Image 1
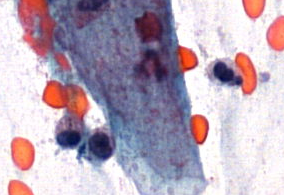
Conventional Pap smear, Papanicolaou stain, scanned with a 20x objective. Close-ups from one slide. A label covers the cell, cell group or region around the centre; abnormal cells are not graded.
No epithelial abnormality (NILM).
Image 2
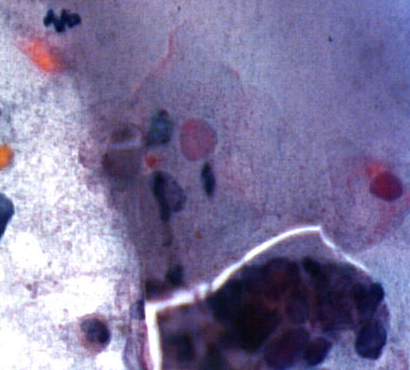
Read as abnormal cells (epithelial cell abnormality).
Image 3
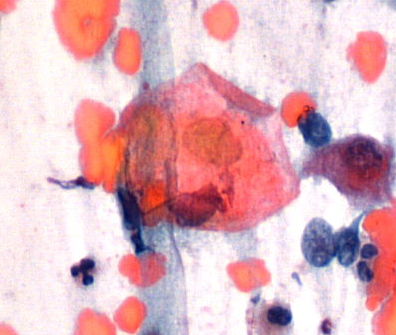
Read as abnormal cells (epithelial cell abnormality).
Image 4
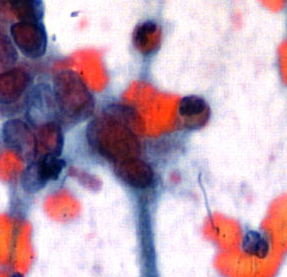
Interpretation: abnormal cells (epithelial cell abnormality).
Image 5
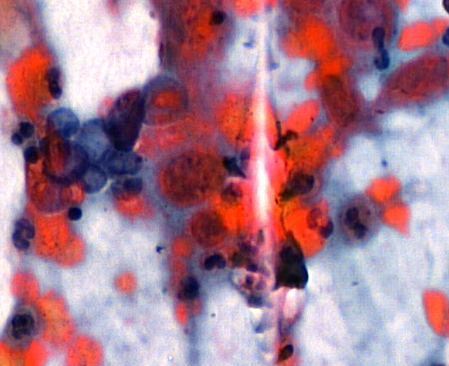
Read as abnormal cells (epithelial cell abnormality).